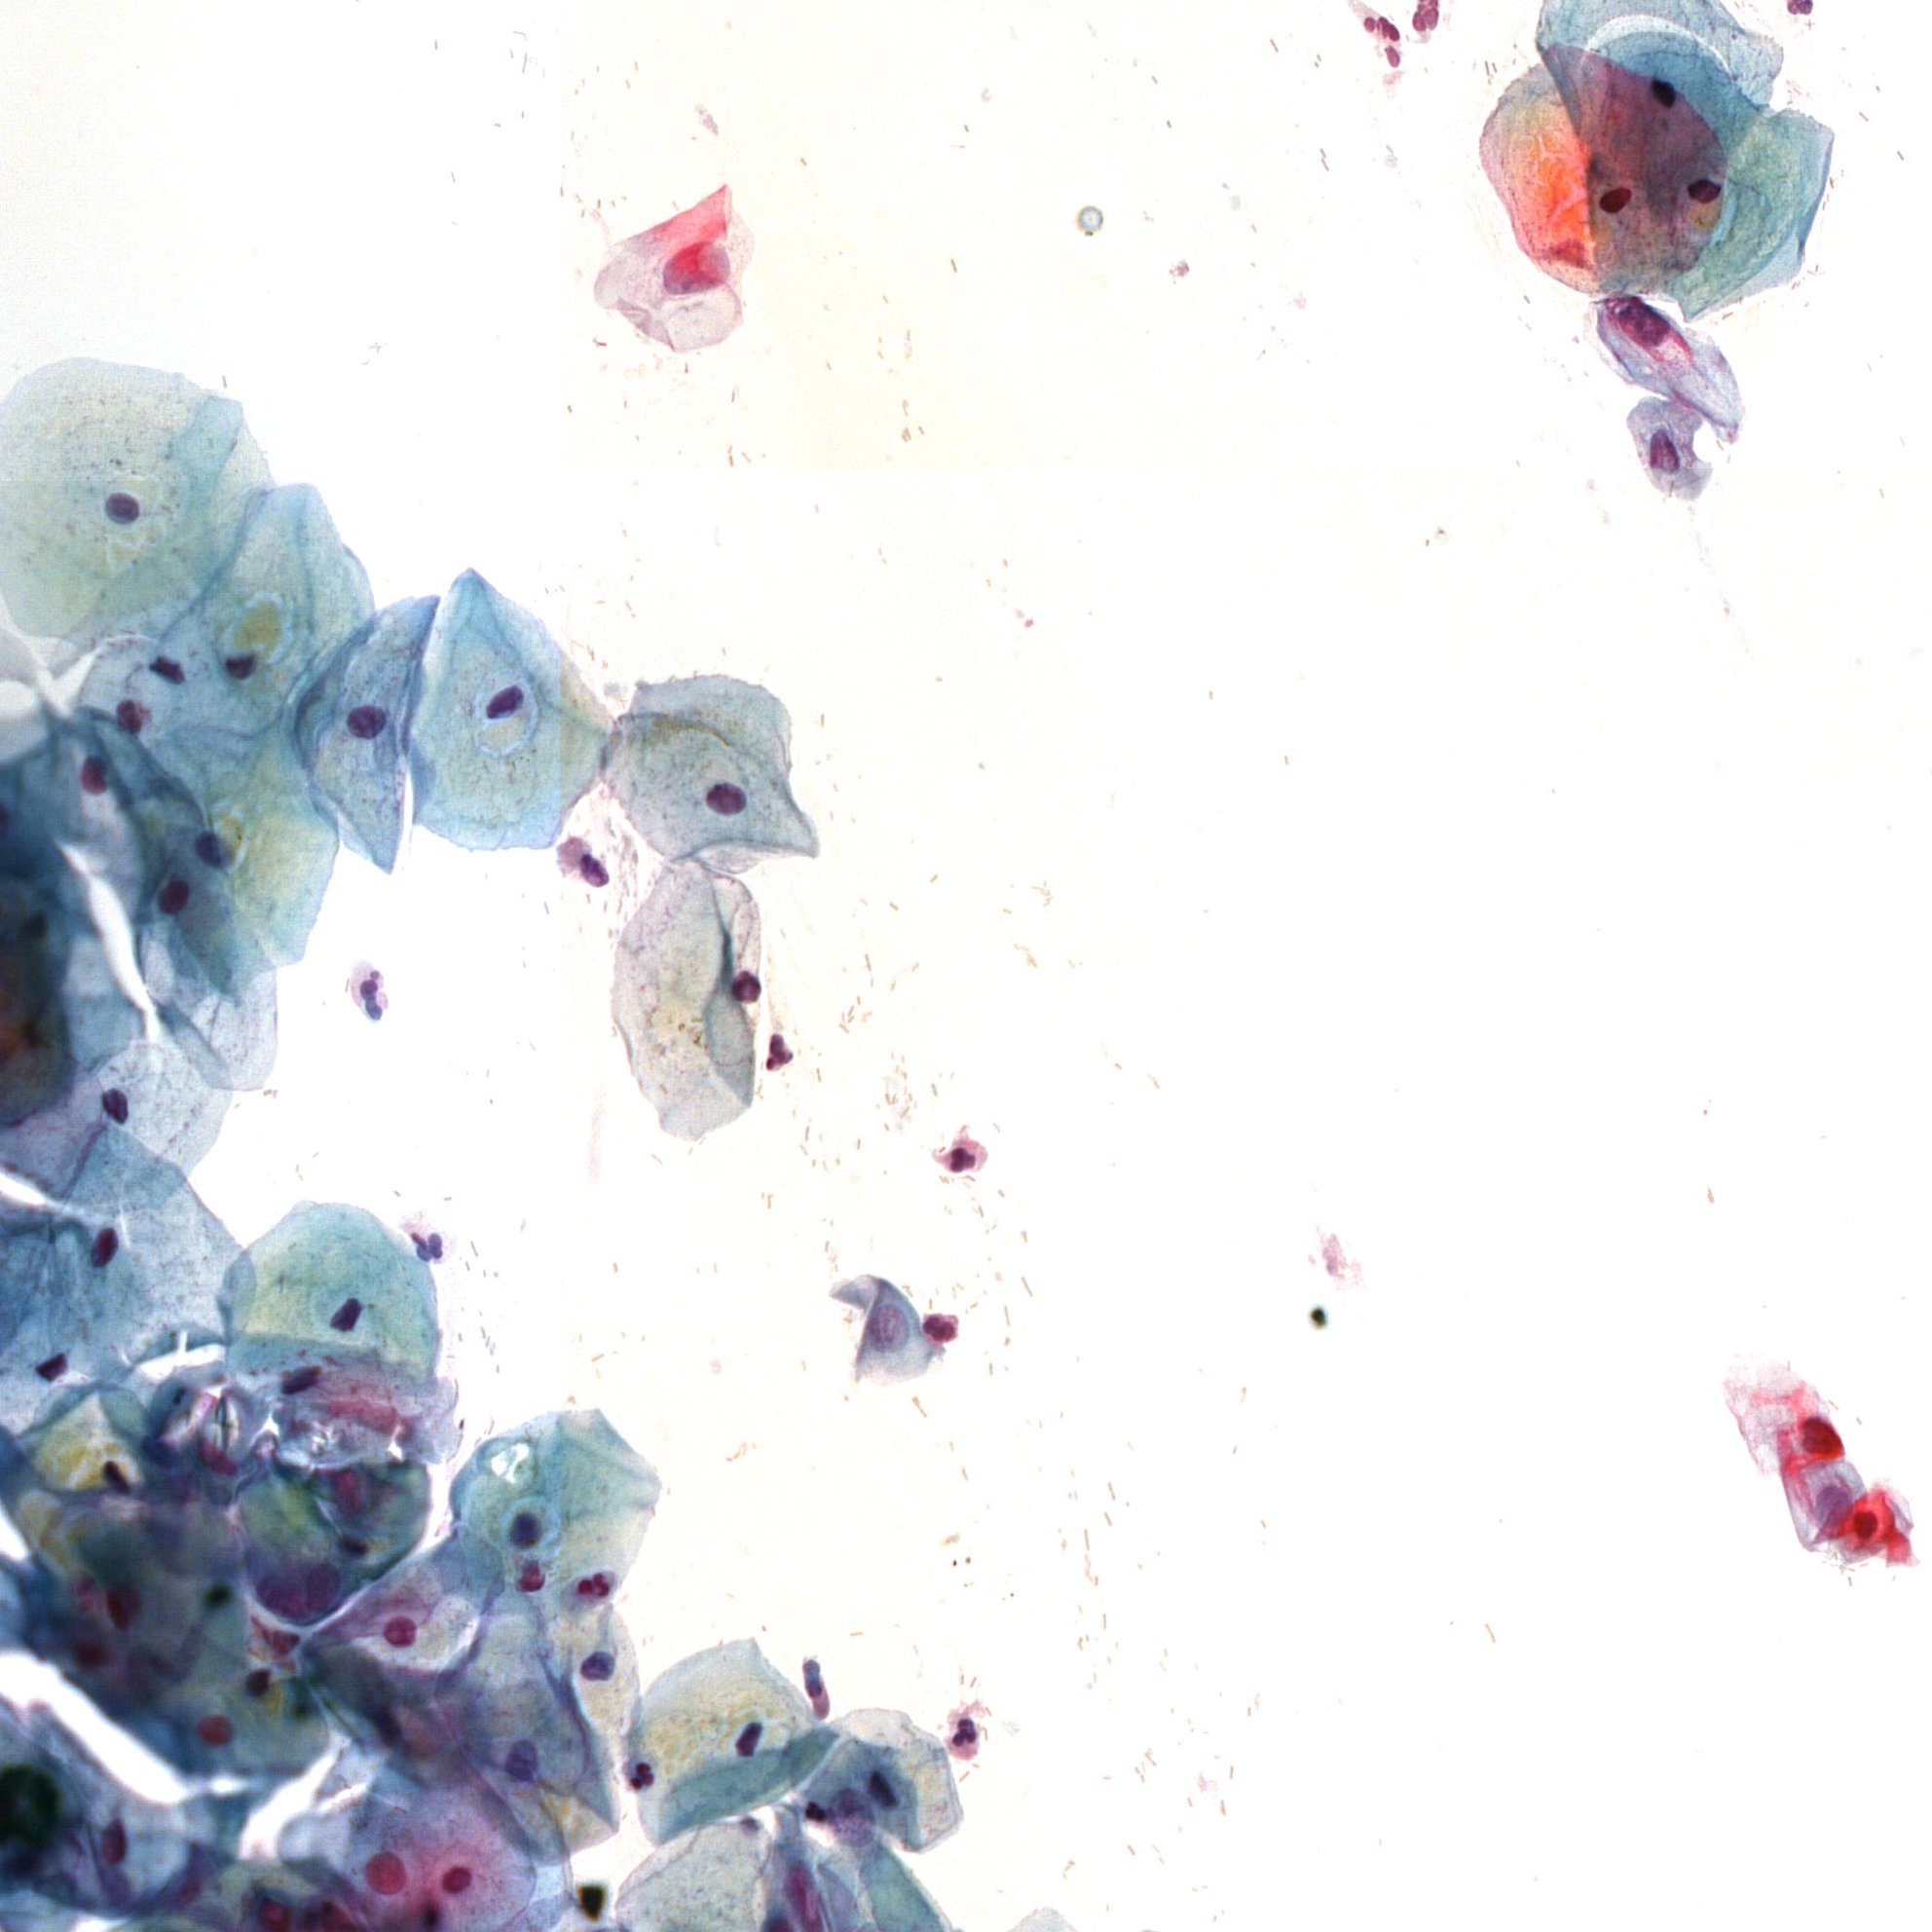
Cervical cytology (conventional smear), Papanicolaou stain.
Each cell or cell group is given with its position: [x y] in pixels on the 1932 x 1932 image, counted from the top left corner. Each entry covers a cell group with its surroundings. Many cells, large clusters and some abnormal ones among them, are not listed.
Epithelial cell abnormality at [670 270]
Normal cells (NILM) at [543 1505]
Unsuitable for assessment at [211 1701]